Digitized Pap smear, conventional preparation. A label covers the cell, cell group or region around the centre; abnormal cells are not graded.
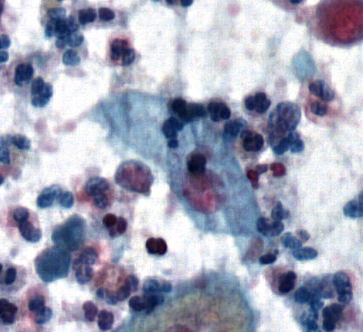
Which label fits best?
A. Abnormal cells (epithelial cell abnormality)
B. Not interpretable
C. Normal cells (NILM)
B. Not interpretable